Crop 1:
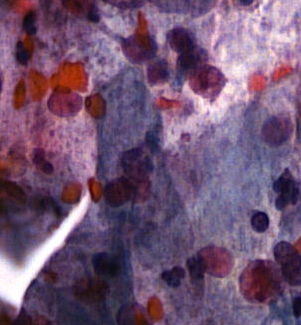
Cervical cytology (conventional smear), Papanicolaou stain.
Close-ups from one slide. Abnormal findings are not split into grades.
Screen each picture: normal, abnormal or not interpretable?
Classified as normal cells (NILM).
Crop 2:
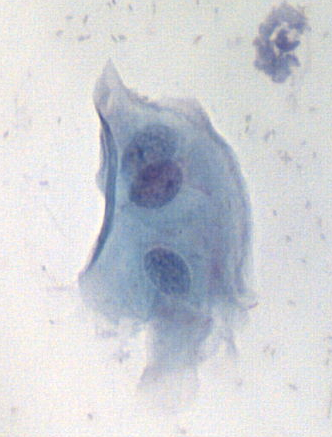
Read as normal cells (NILM).
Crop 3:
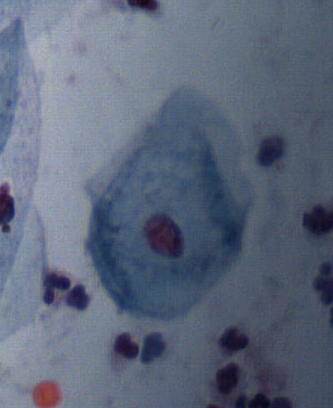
Normal cells (NILM).
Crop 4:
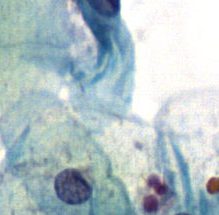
Seen here: normal cells (NILM).
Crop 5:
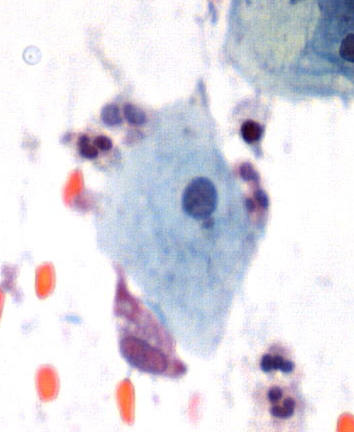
Classified as normal cells (NILM).